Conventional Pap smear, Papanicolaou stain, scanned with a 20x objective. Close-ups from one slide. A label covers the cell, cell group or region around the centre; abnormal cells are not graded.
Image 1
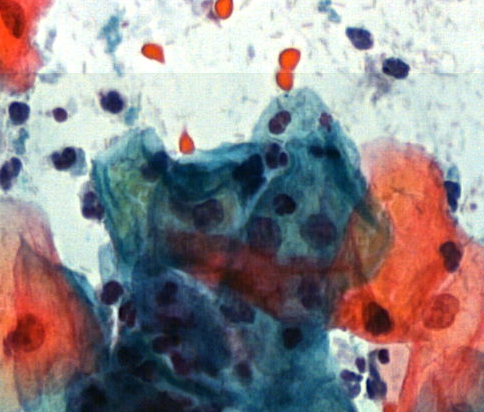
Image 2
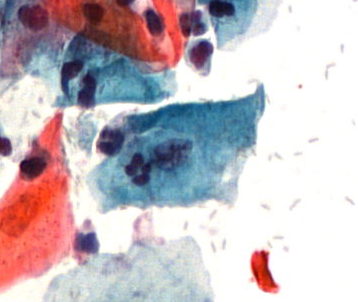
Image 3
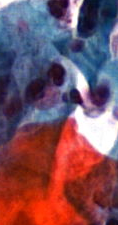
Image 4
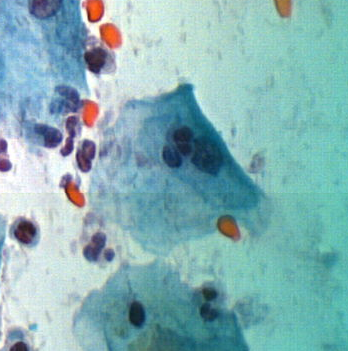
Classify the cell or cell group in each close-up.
Image 1: abnormal cells (epithelial cell abnormality)
Image 2: abnormal cells (epithelial cell abnormality)
Image 3: normal cells (NILM)
Image 4: normal cells (NILM)